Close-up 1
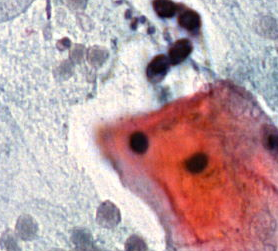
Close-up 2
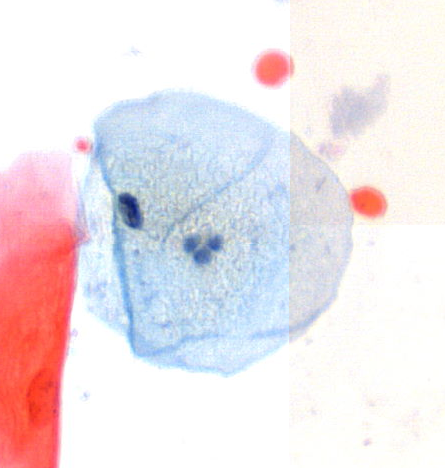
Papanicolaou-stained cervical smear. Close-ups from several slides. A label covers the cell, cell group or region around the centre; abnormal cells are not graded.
Close-up 1: not interpretable
Close-up 2: negative for intraepithelial lesion or malignancy (NILM)